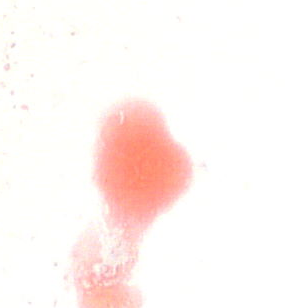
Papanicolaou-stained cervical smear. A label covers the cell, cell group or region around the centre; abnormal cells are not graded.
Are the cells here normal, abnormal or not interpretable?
Read as not suitable for evaluation.